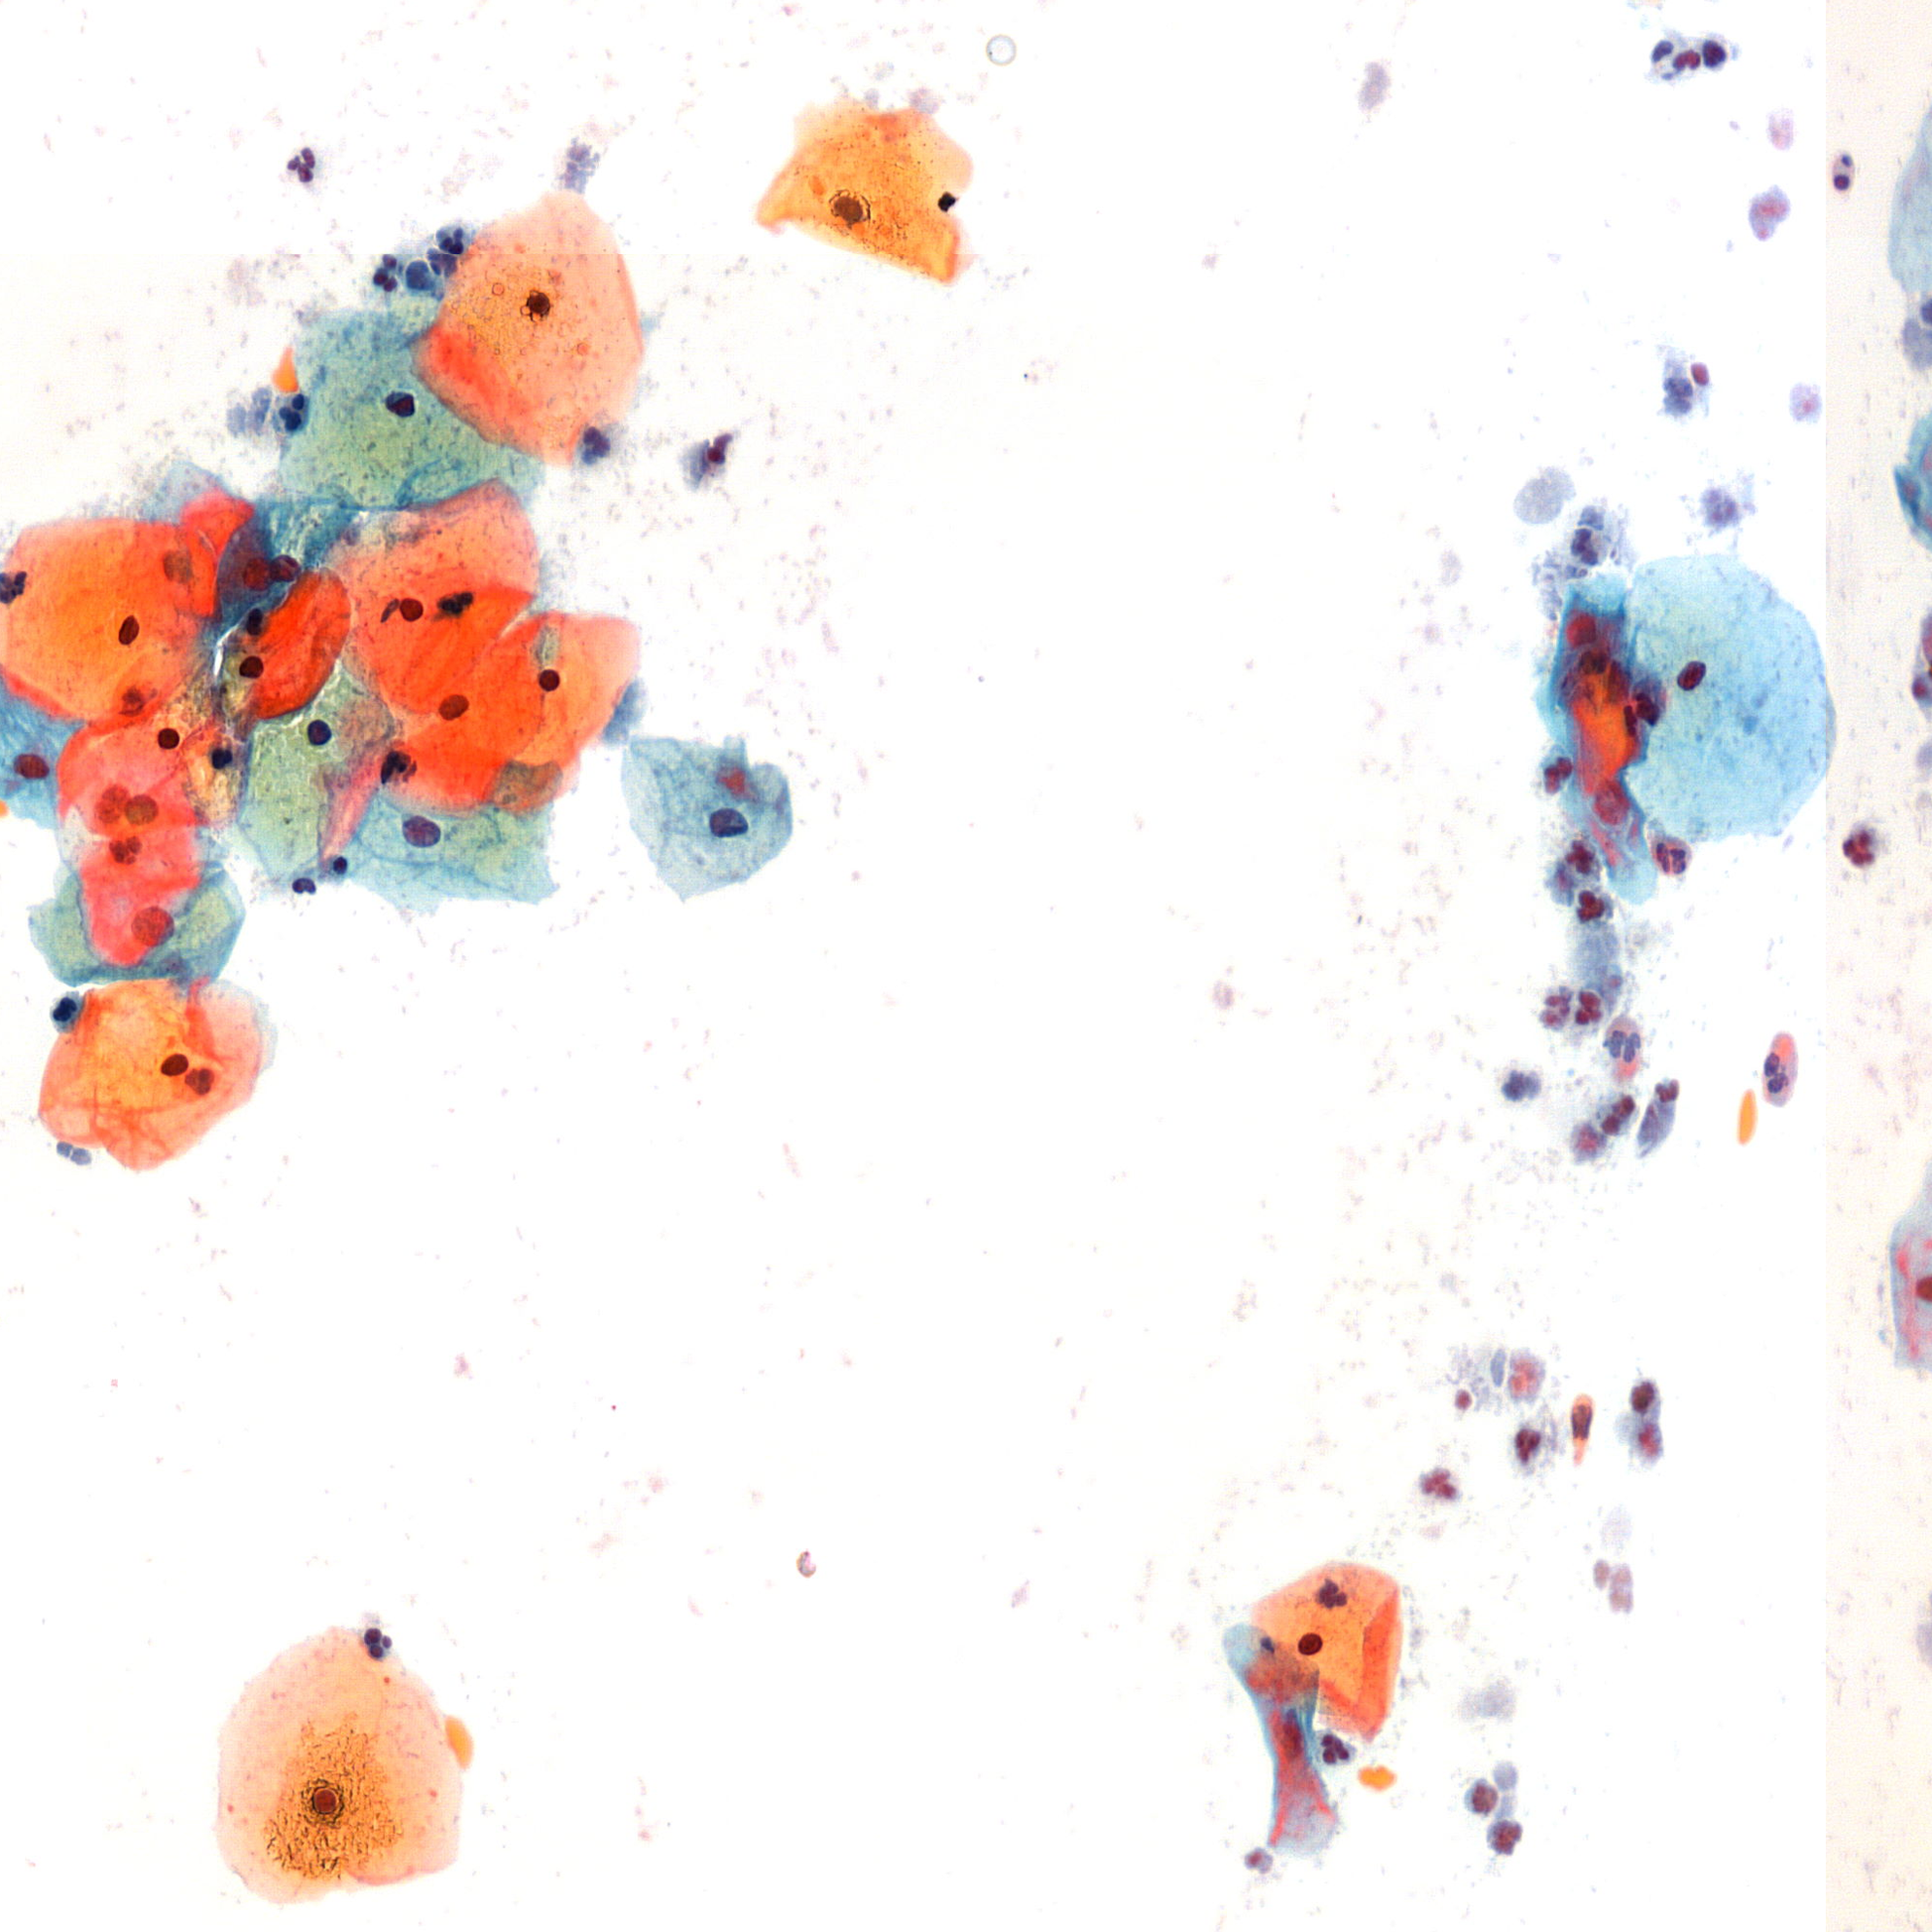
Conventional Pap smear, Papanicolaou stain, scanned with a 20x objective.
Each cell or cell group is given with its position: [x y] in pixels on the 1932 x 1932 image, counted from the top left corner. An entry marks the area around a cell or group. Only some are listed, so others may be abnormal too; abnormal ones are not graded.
Negative for intraepithelial lesion or malignancy (NILM): [393 417]; [1695 698]; [27 747]
Unsuitable for assessment: [1920 475]; [1916 1282]